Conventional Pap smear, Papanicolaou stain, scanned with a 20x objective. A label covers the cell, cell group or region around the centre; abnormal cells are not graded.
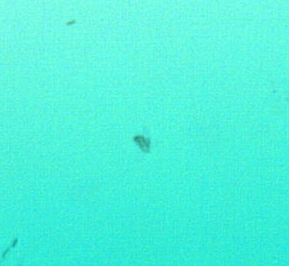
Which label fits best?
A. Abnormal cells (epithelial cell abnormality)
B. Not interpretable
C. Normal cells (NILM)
B. Not interpretable